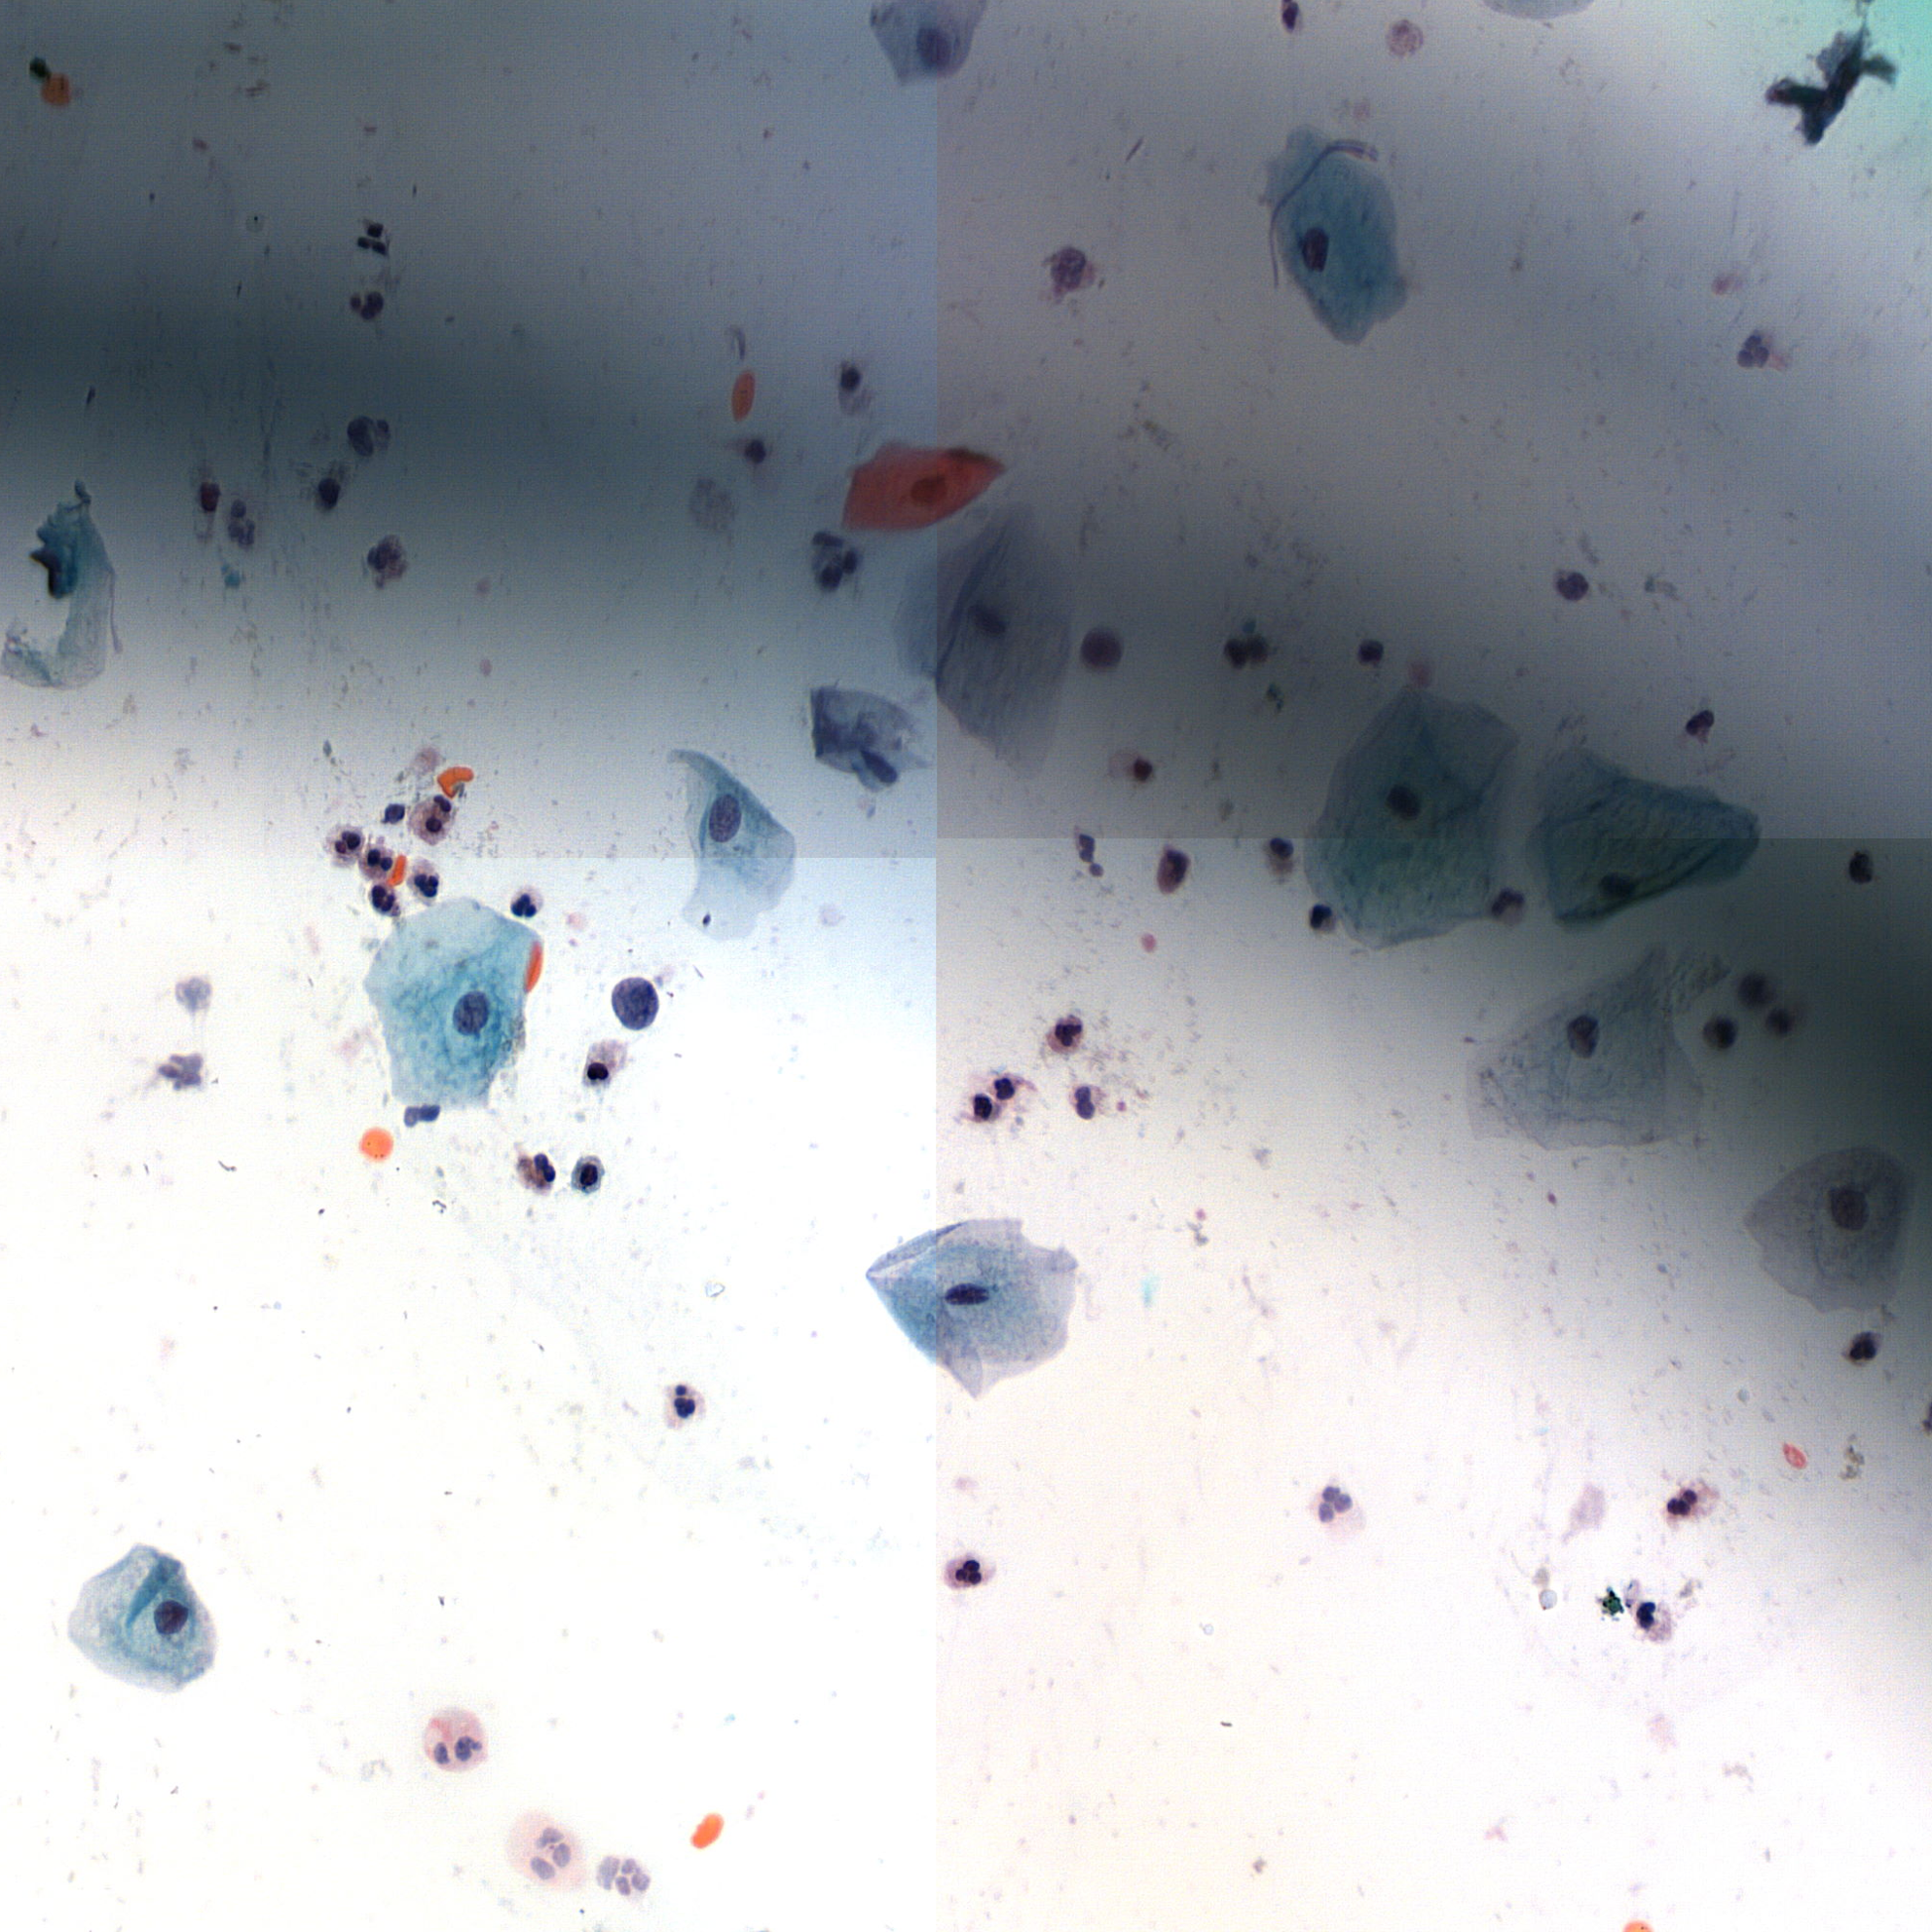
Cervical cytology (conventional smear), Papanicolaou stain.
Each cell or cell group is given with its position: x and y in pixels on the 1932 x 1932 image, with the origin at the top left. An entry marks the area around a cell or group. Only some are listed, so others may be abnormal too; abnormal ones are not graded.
Normal cells (NILM) at x=922, y=33
Abnormal cells (epithelial cell abnormality) at x=1337, y=238
Normal cells (NILM) at x=1408, y=818
Normal cells (NILM) at x=447, y=1003
Normal cells (NILM) at x=970, y=1302
Abnormal cells (epithelial cell abnormality) at x=141, y=1616